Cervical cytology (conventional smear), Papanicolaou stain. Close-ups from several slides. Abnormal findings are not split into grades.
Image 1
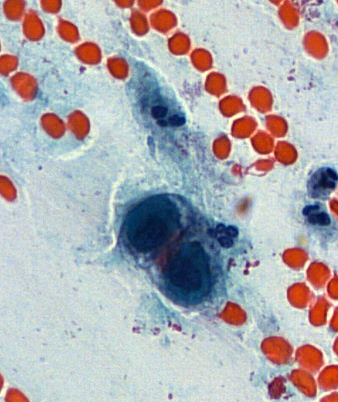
Classified as epithelial cell abnormality.
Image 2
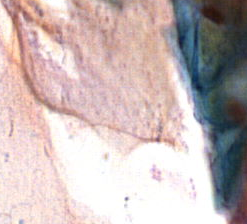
Read as unsuitable for assessment.
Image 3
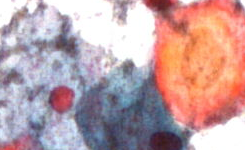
Classified as negative for intraepithelial lesion or malignancy (NILM).
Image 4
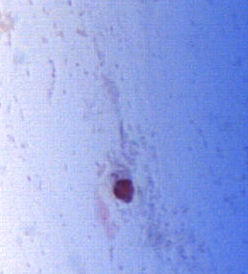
Unsuitable for assessment.
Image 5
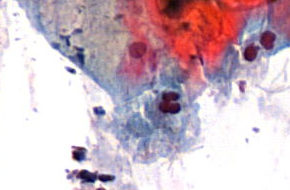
Read as unsuitable for assessment.
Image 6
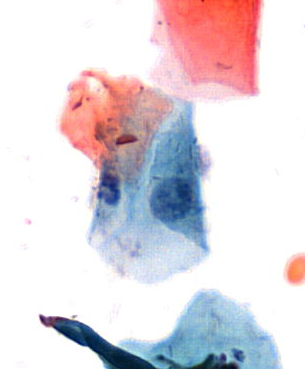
Seen here: negative for intraepithelial lesion or malignancy (NILM).